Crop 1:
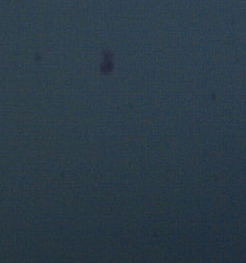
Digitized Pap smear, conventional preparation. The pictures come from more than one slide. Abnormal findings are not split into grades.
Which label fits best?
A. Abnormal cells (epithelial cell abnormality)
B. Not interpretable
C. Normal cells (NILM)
B. Not interpretable
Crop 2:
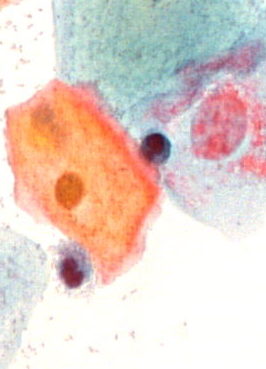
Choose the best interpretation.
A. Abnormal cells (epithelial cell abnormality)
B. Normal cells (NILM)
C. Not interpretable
A. Abnormal cells (epithelial cell abnormality)
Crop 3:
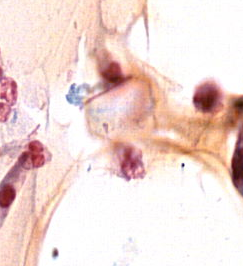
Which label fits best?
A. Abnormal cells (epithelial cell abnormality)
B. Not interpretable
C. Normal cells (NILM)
A. Abnormal cells (epithelial cell abnormality)